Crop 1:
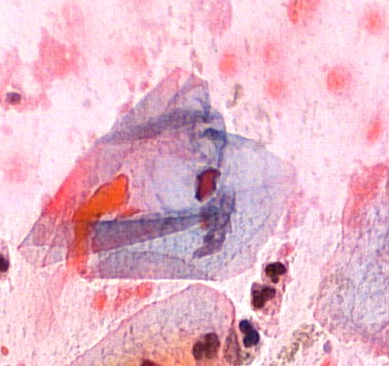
Cervical cytology (conventional smear), Papanicolaou stain.
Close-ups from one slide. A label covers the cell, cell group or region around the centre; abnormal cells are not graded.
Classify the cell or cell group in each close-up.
Read as normal, NILM.
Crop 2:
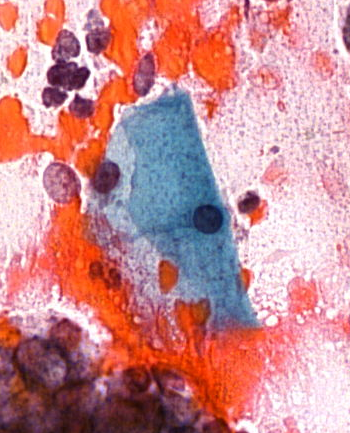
Interpretation: normal, NILM.
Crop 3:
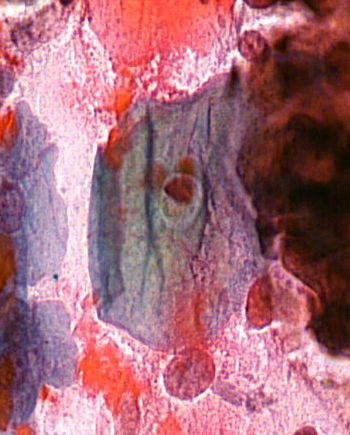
Interpretation: not interpretable.